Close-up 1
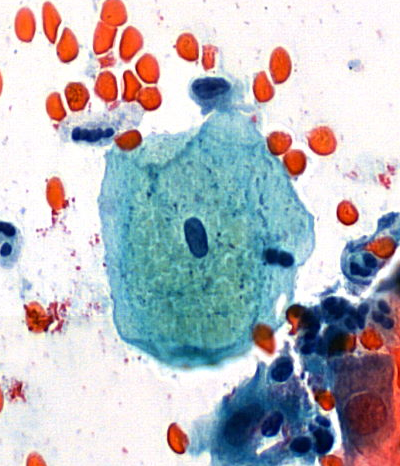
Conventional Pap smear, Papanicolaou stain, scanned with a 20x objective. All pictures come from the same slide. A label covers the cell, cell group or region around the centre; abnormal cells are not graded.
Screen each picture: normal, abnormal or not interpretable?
Interpretation: normal, NILM.
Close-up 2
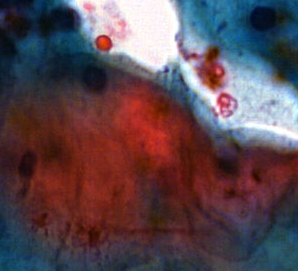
Not suitable for evaluation.
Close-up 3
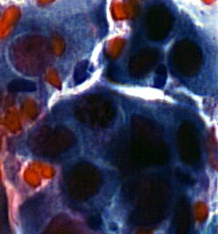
Read as abnormal epithelial cells.
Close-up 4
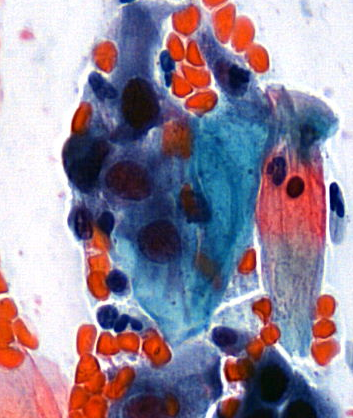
Classified as abnormal epithelial cells.